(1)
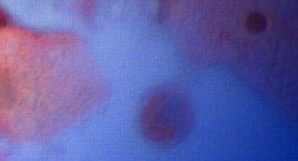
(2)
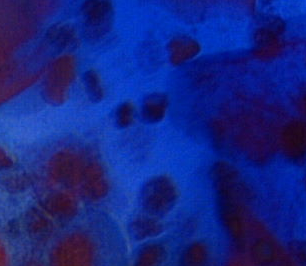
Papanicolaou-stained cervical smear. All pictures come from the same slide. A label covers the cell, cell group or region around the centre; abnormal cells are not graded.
Image 1: not suitable for evaluation
Image 2: not suitable for evaluation